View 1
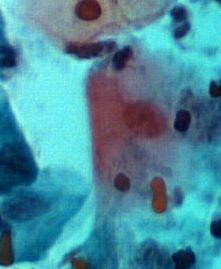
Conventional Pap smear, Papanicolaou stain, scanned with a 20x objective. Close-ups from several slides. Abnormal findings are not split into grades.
{"screening_result": "normal cells (NILM)"}
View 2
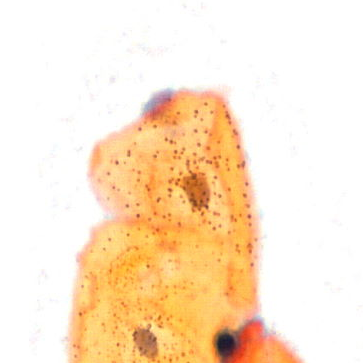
{"screening_result": "normal cells (NILM)"}